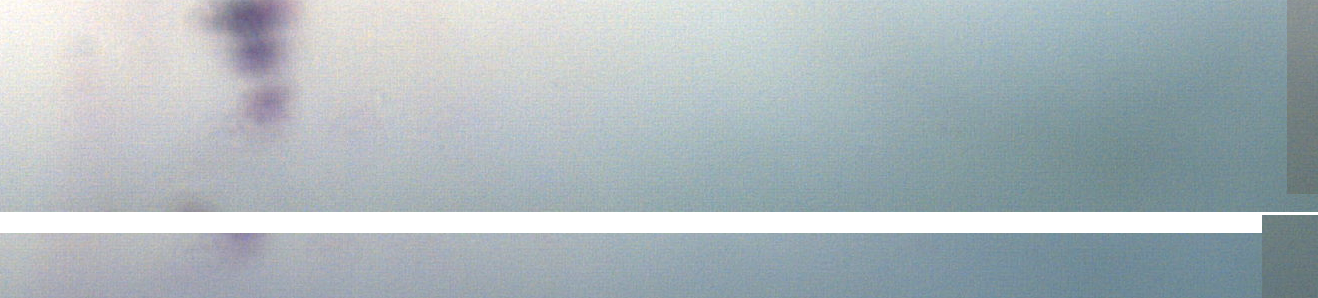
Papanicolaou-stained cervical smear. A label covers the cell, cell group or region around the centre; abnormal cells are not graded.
Seen here: not suitable for evaluation.